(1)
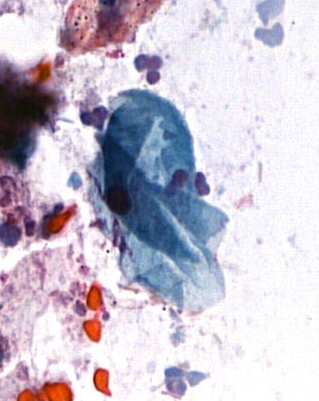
Papanicolaou-stained cervical smear.
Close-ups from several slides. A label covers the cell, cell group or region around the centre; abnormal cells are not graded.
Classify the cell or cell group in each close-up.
Classified as not interpretable.
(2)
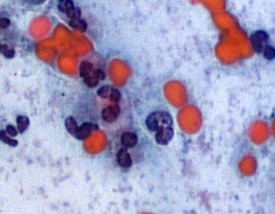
Not interpretable.
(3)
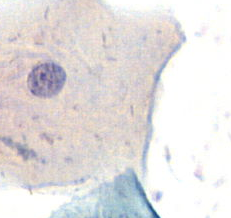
Classified as normal cells (NILM).
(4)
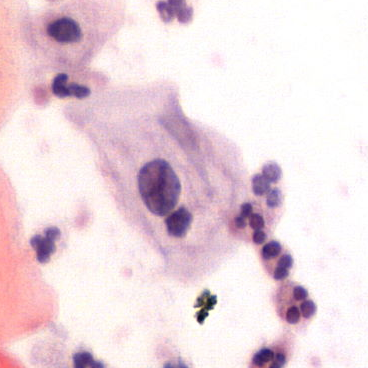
Abnormal cells (epithelial cell abnormality).
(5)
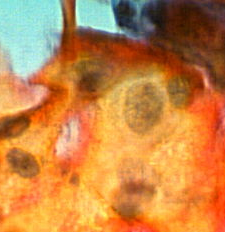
Seen here: abnormal cells (epithelial cell abnormality).
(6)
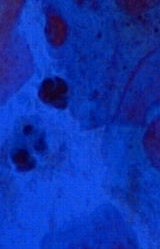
Classified as not interpretable.
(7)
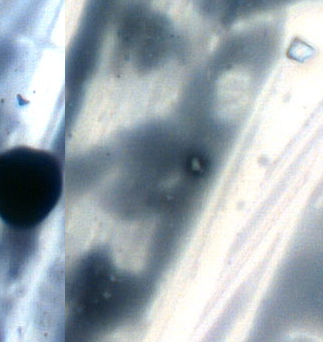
Interpretation: not interpretable.
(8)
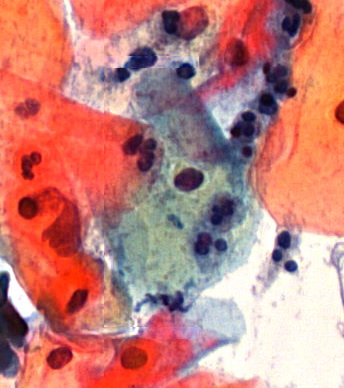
Read as normal cells (NILM).